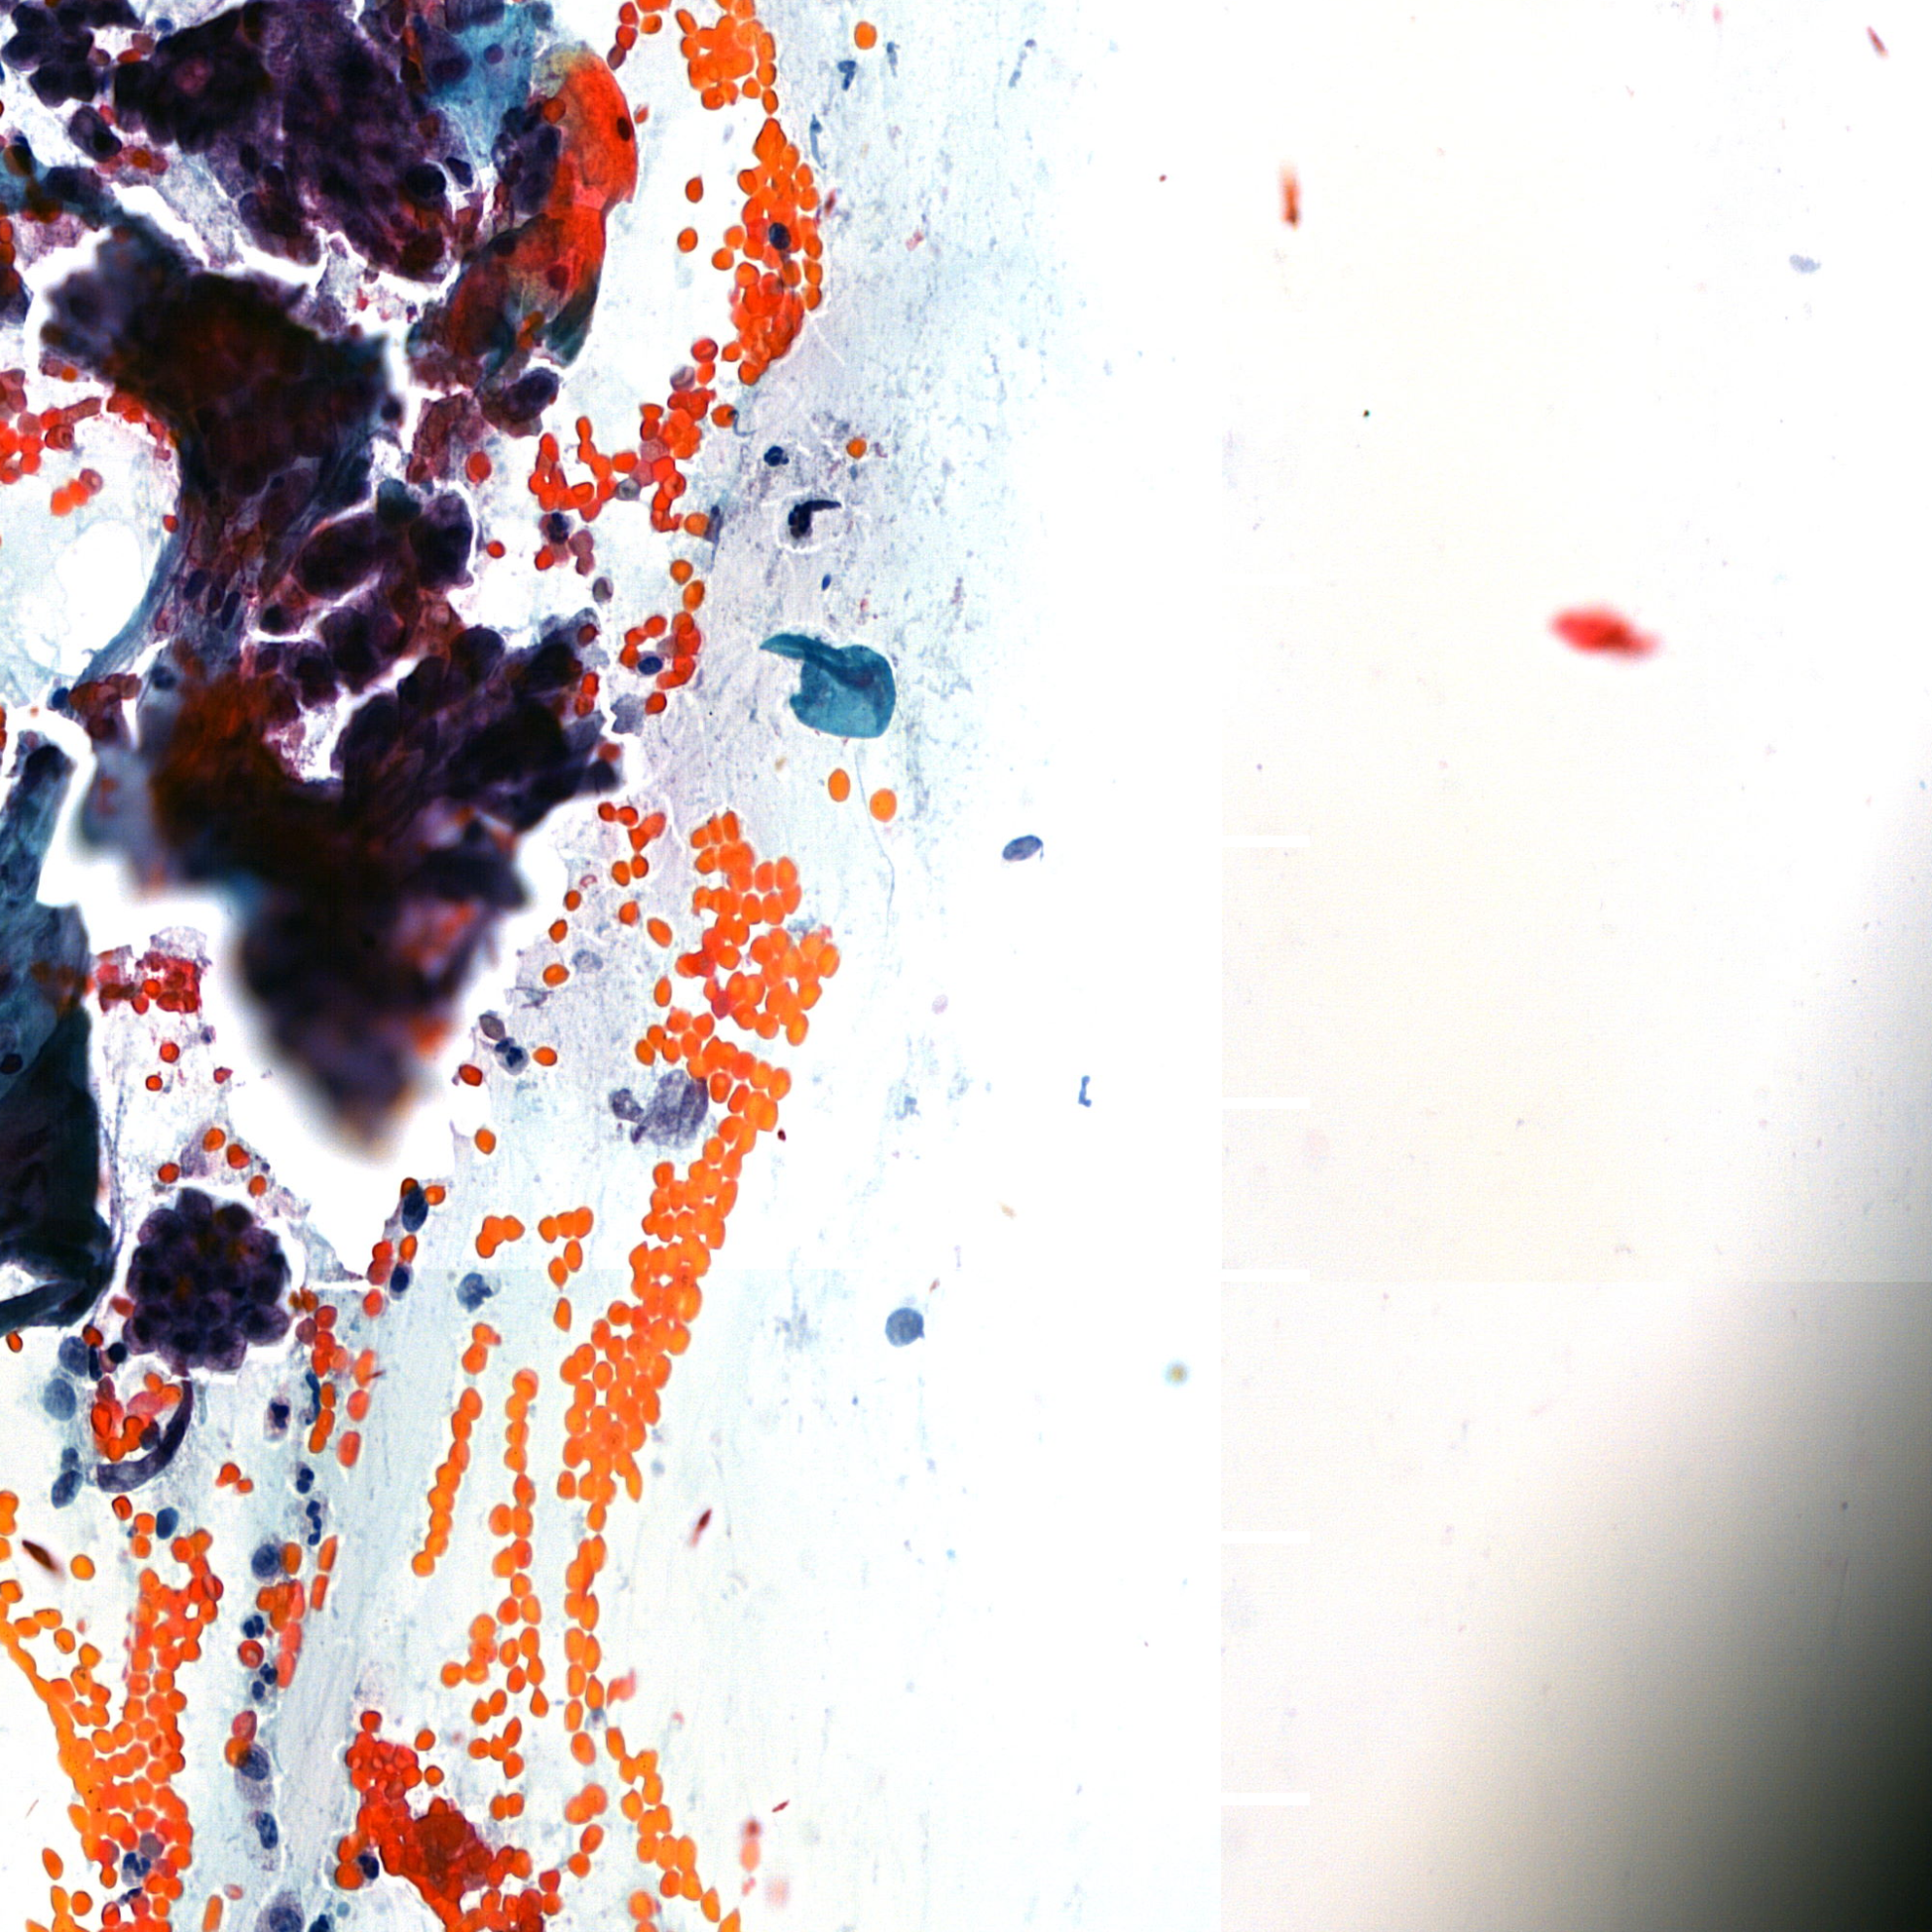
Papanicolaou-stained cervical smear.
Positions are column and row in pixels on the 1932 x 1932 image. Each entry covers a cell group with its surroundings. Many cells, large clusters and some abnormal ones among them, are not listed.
- column 723, row 52: normal cells (NILM)
- column 378, row 409: not interpretable
- column 379, row 539: abnormal epithelial cells
- column 590, row 692: abnormal epithelial cells
- column 842, row 692: normal cells (NILM)